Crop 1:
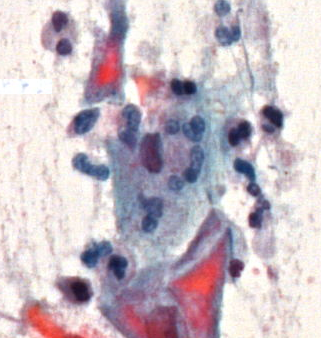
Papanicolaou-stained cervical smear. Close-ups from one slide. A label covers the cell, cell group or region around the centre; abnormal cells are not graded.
Interpretation: not interpretable.
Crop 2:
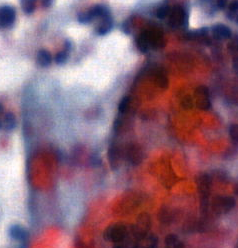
Interpretation: not interpretable.
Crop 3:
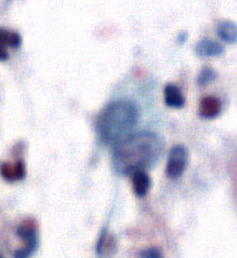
Classified as not interpretable.
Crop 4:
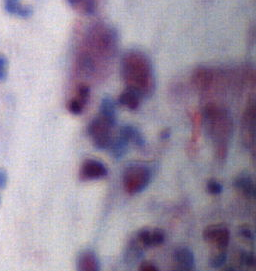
Not interpretable.
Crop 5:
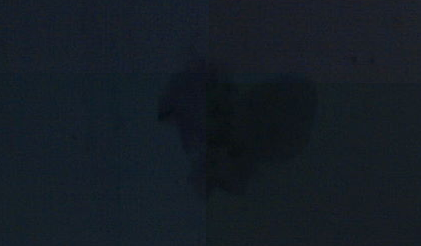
Read as not interpretable.
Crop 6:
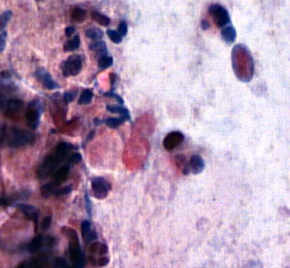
Interpretation: not interpretable.